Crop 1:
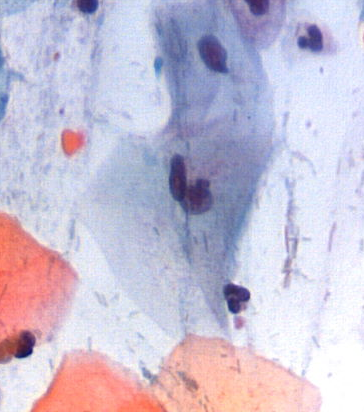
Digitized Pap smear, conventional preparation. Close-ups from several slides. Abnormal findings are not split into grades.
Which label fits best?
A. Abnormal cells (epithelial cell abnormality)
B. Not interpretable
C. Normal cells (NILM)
C. Normal cells (NILM)
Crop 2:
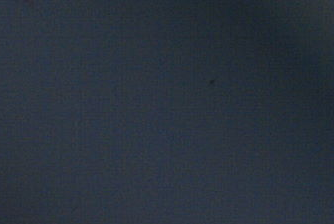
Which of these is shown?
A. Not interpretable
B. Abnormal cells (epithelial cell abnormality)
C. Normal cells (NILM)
A. Not interpretable
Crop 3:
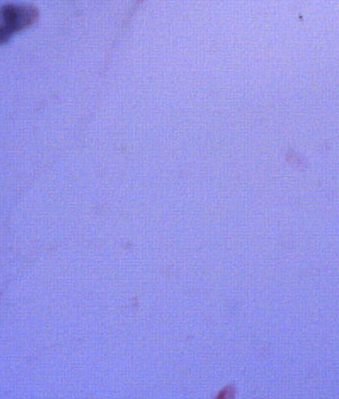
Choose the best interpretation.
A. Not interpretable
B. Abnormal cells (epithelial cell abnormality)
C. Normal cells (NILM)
A. Not interpretable